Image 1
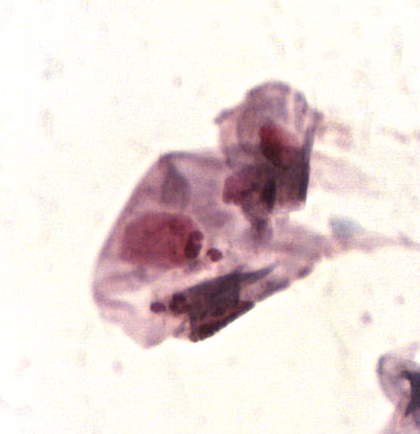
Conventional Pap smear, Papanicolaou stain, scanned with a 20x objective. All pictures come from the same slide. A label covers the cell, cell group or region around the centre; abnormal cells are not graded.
Screening result: abnormal epithelial cells
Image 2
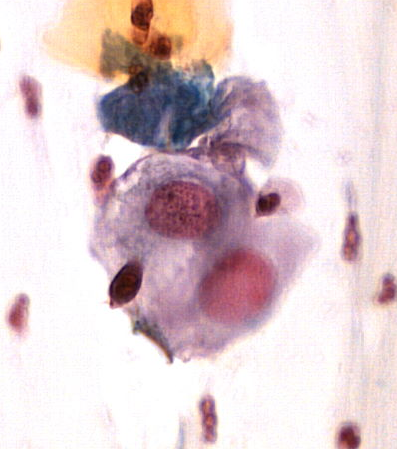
Screening result: abnormal epithelial cells
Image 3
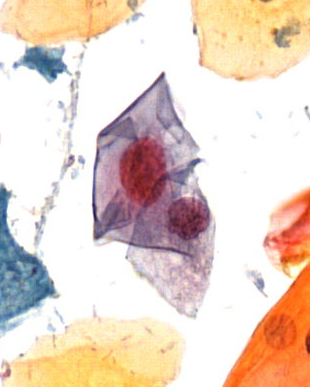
Screening result: abnormal epithelial cells
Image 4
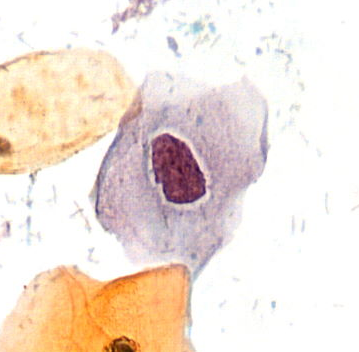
Screening result: abnormal epithelial cells
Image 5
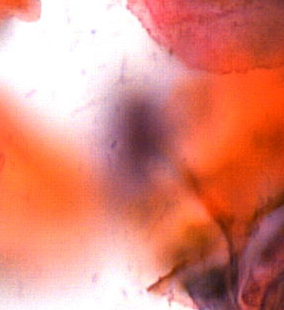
Screening result: unsuitable for assessment